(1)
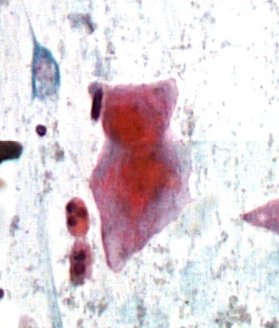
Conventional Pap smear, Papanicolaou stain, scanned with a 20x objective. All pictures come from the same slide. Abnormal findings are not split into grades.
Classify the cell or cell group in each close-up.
Abnormal epithelial cells.
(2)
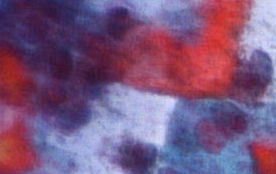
Read as not suitable for evaluation.
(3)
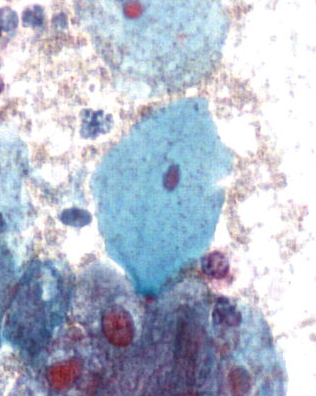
Classified as negative for intraepithelial lesion or malignancy (NILM).
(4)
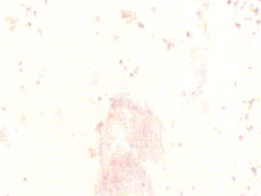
Read as not suitable for evaluation.
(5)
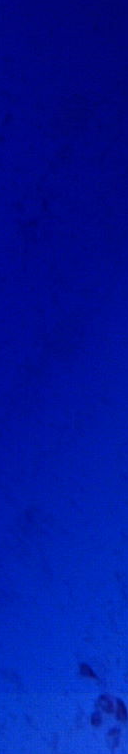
Interpretation: not suitable for evaluation.
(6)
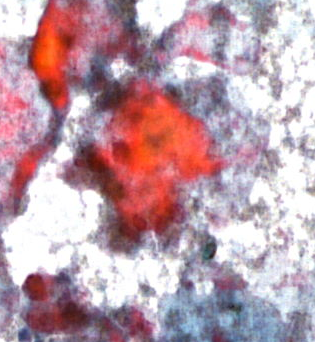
Not suitable for evaluation.
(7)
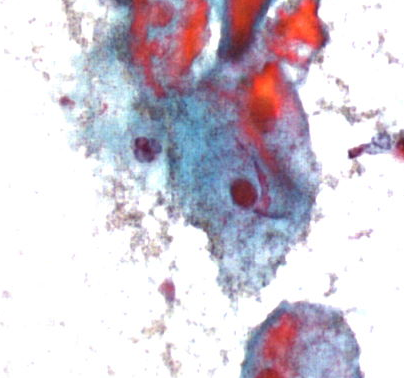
Read as negative for intraepithelial lesion or malignancy (NILM).
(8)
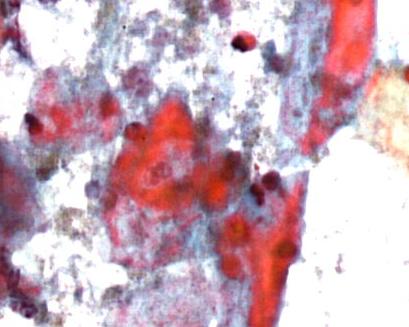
Classified as not suitable for evaluation.